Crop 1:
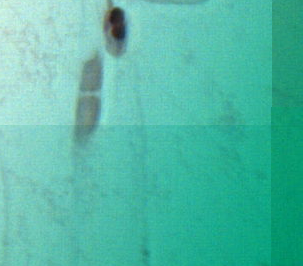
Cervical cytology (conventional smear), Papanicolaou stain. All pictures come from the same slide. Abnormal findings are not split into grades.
Read as not suitable for evaluation.
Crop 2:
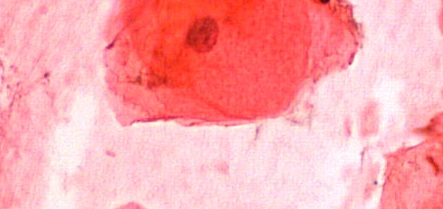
Not suitable for evaluation.
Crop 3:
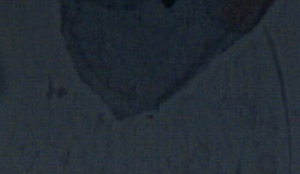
Classified as not suitable for evaluation.
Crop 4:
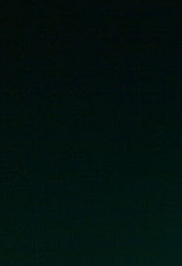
Classified as not suitable for evaluation.
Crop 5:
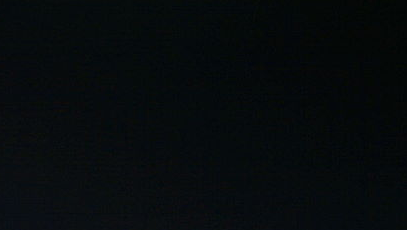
Classified as not suitable for evaluation.
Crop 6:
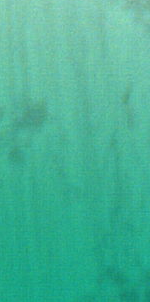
Not suitable for evaluation.
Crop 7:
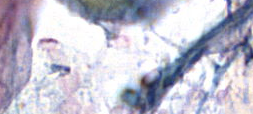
Seen here: not suitable for evaluation.
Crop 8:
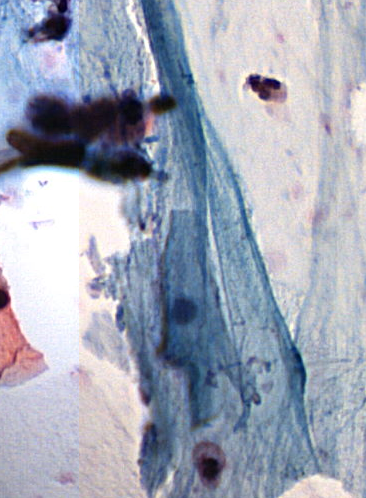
Read as not suitable for evaluation.